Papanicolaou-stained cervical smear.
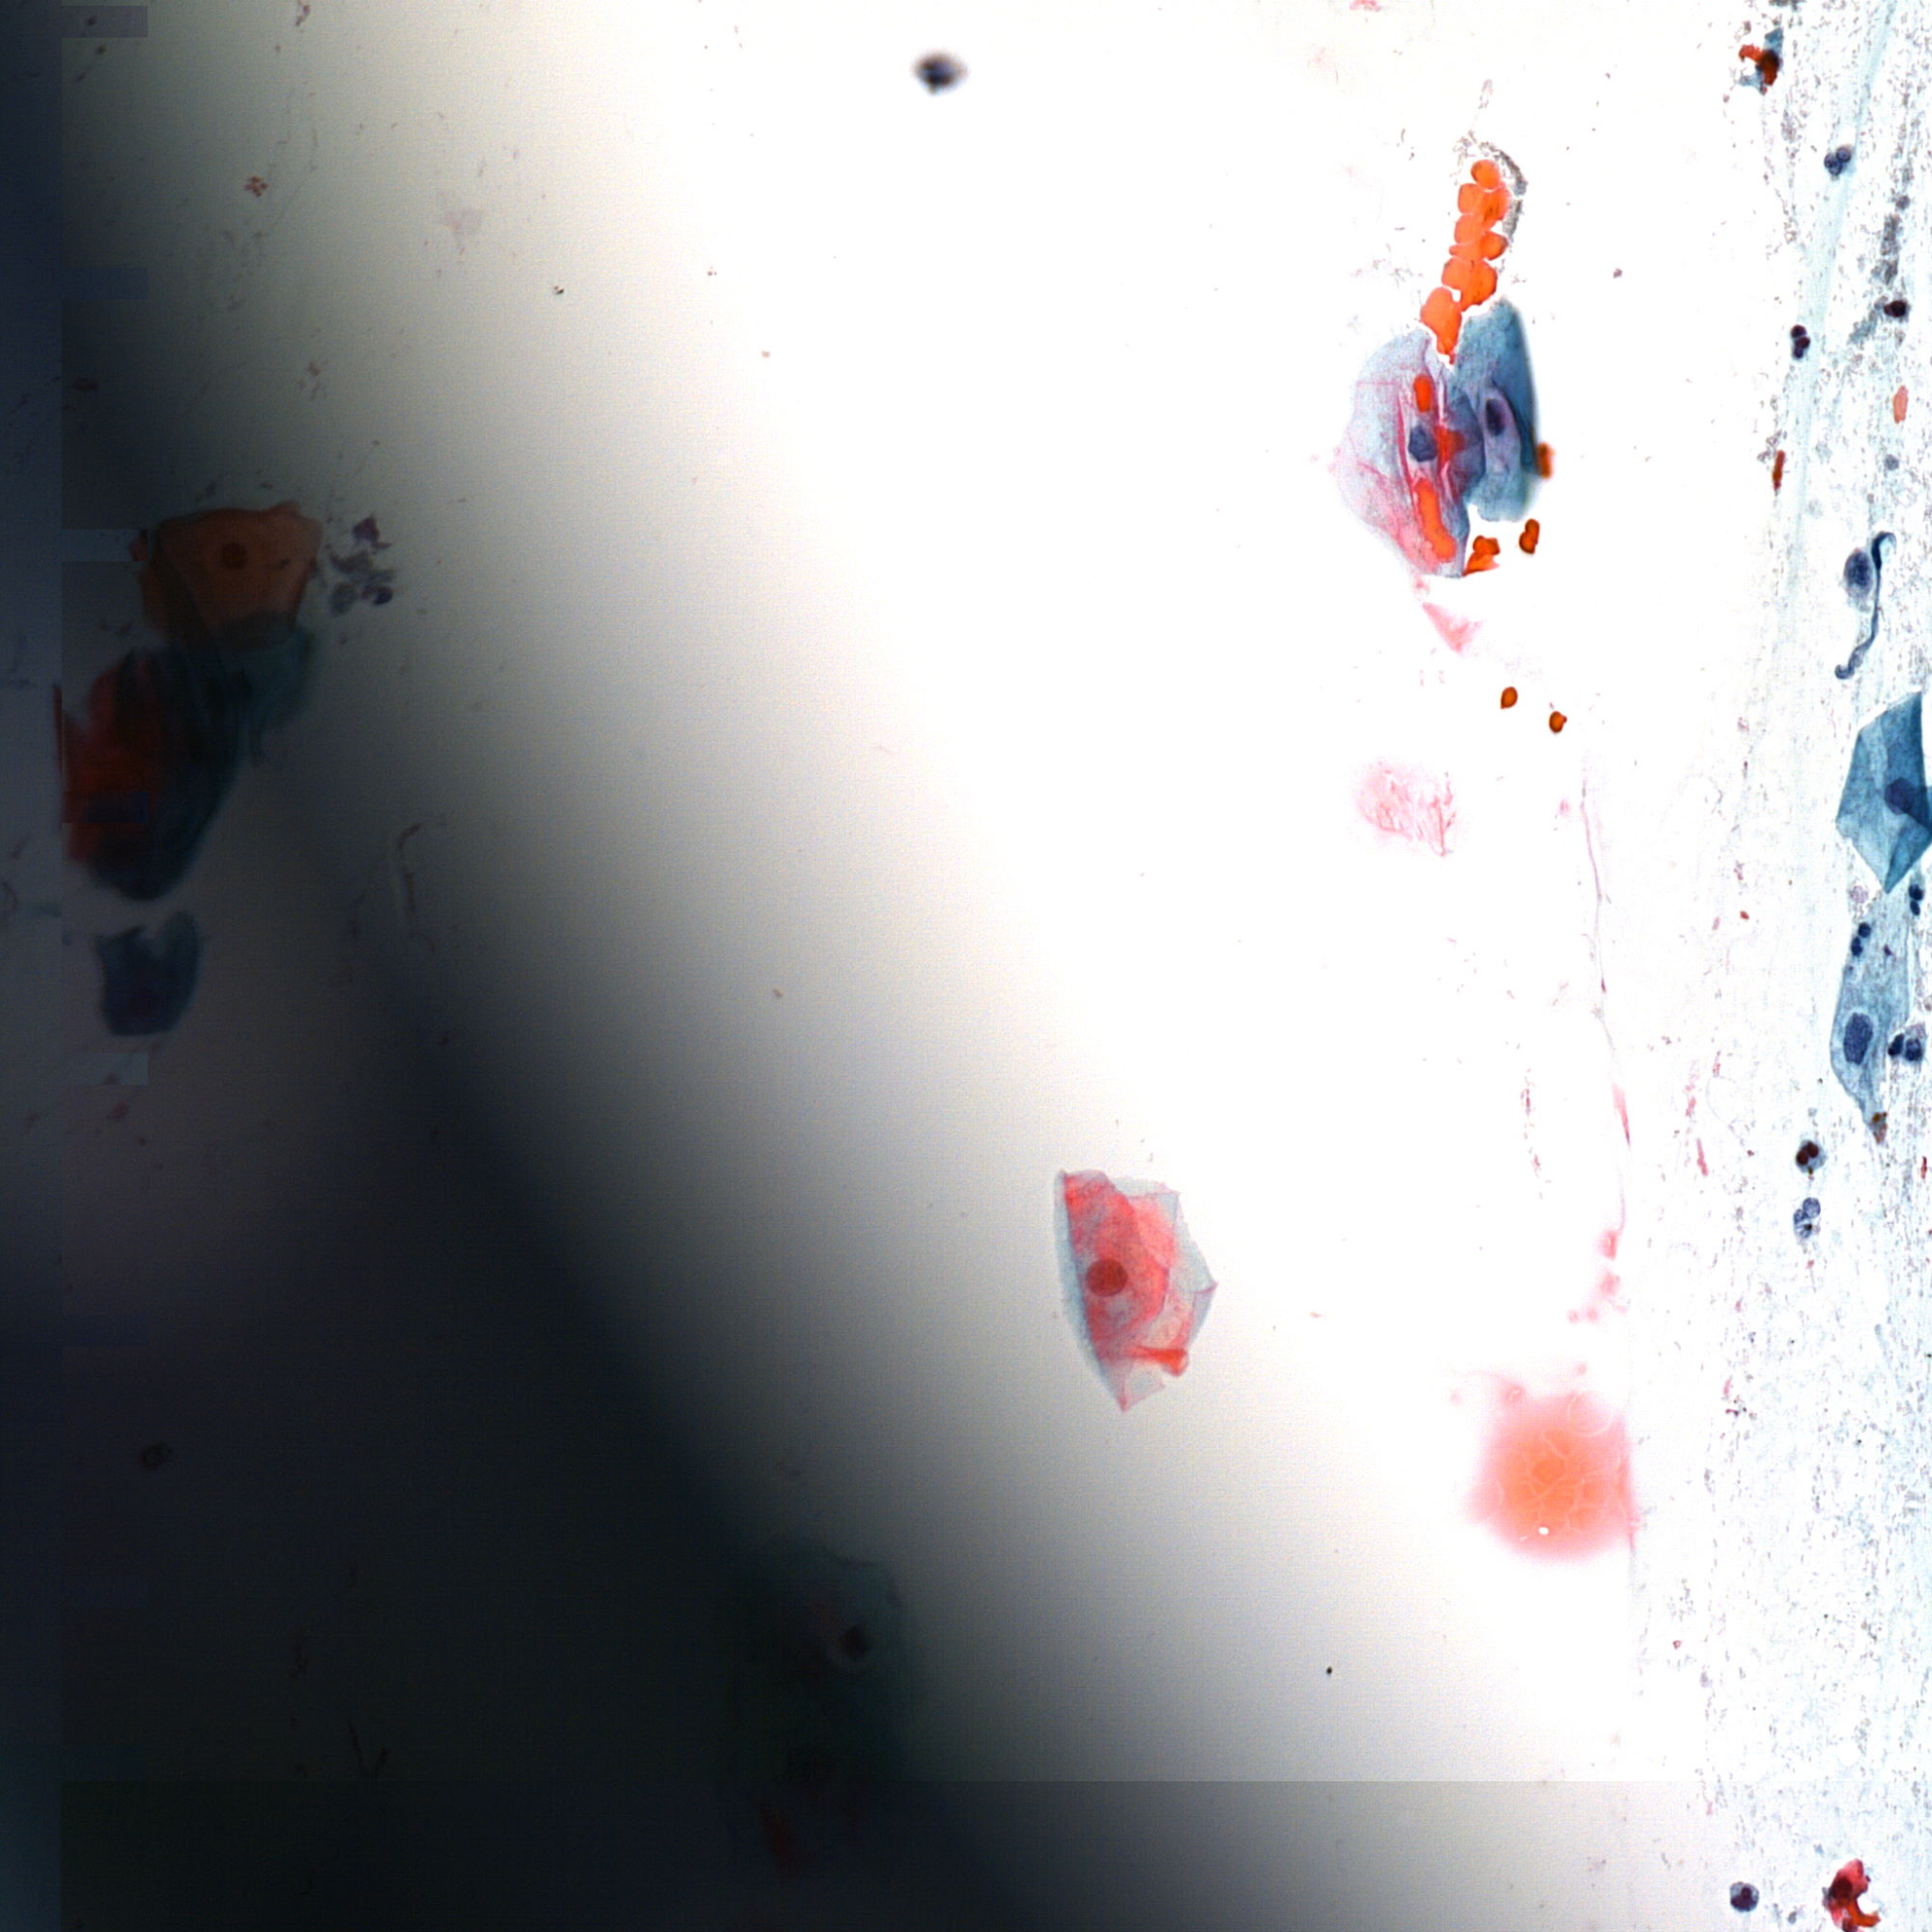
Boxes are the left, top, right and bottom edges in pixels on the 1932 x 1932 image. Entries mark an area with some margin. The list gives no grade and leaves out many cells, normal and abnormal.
1. Abnormal cells (epithelial cell abnormality): left=1745, top=849, right=1932, bottom=1188